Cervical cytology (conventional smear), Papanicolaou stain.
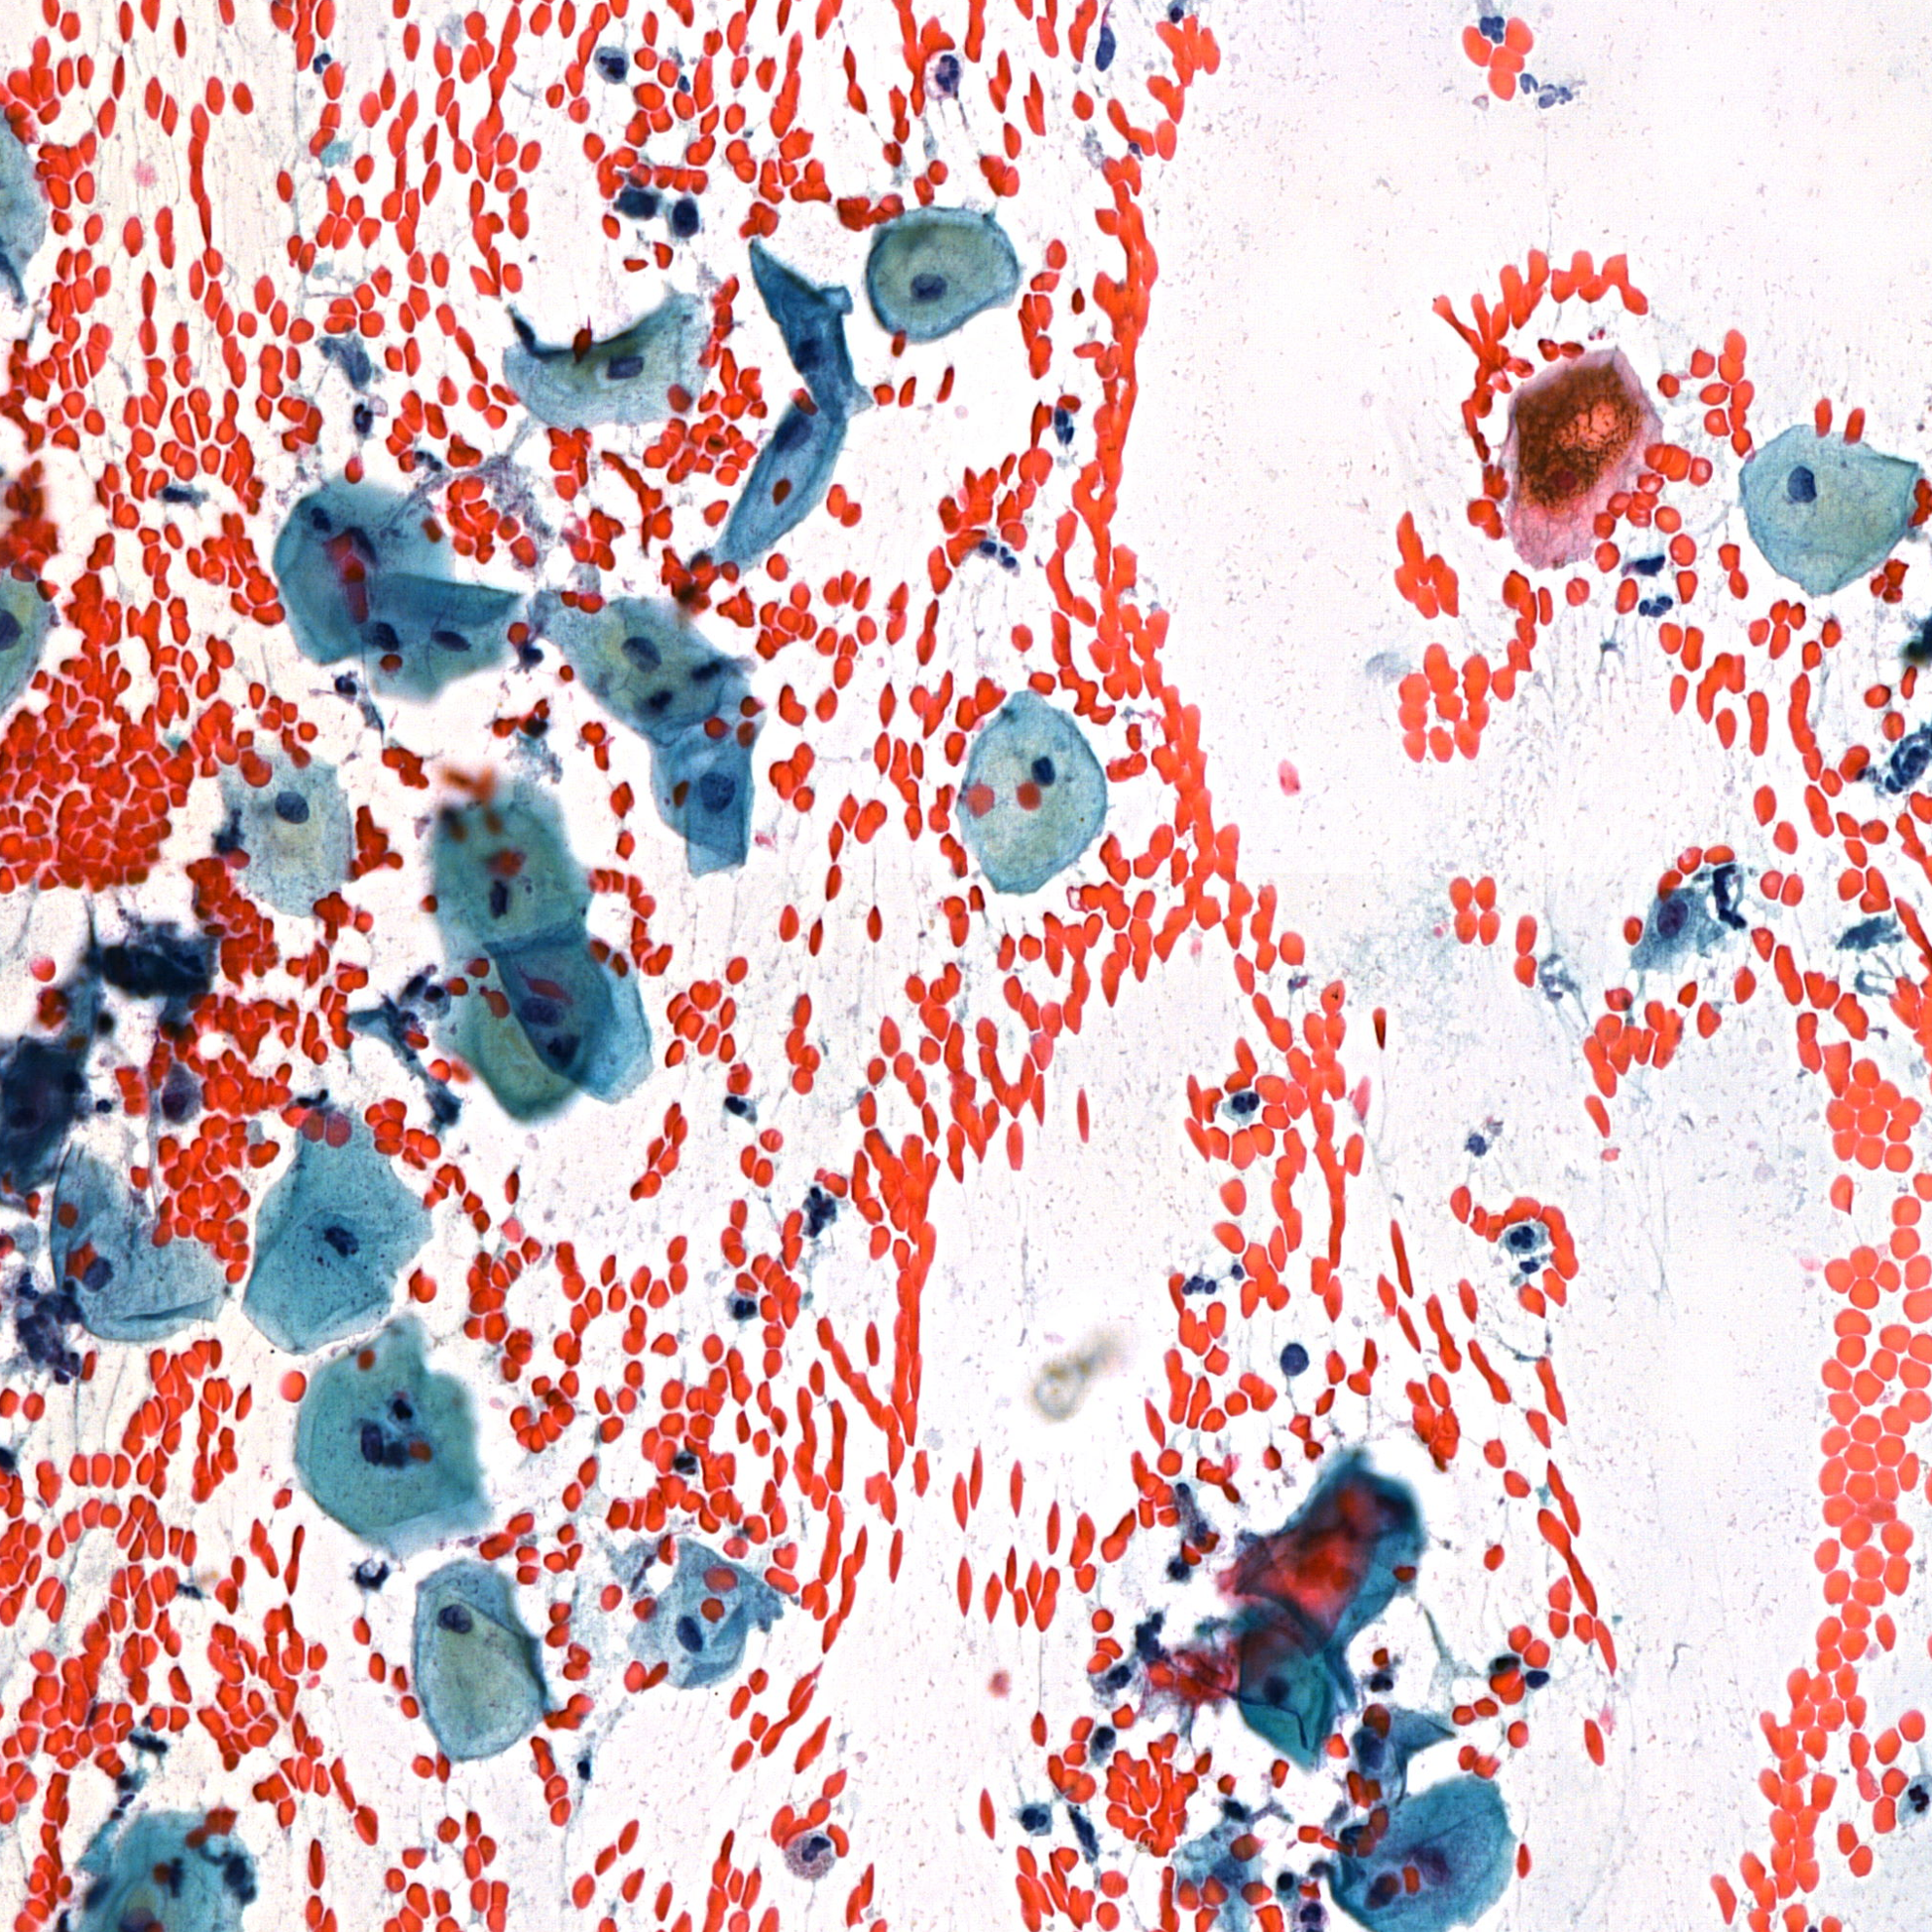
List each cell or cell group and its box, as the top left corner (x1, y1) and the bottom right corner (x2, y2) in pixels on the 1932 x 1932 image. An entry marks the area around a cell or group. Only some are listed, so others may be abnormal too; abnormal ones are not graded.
Abnormal cells (epithelial cell abnormality): x1=1551, y1=796, x2=1864, y2=1064; x1=197, y1=1232, x2=576, y2=1643
Negative for intraepithelial lesion or malignancy (NILM): x1=1648, y1=344, x2=1931, y2=681; x1=532, y1=1530, x2=744, y2=1740; x1=592, y1=1542, x2=824, y2=1784; x1=325, y1=1479, x2=645, y2=1851